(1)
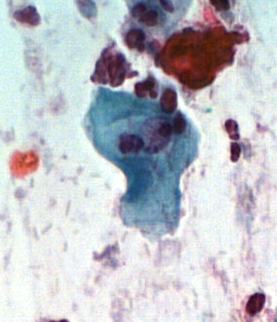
Digitized Pap smear, conventional preparation.
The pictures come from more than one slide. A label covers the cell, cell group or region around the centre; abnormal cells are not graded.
Read as normal, NILM.
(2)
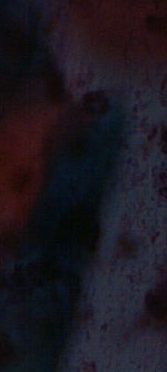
Not suitable for evaluation.
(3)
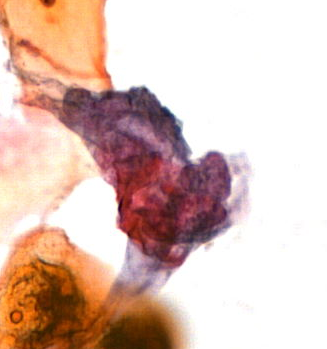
Classified as epithelial cell abnormality.
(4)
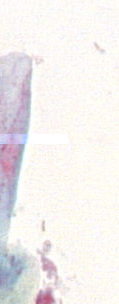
Read as not suitable for evaluation.
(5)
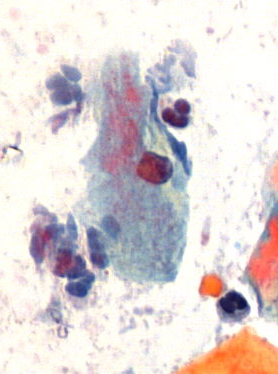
Normal, NILM.
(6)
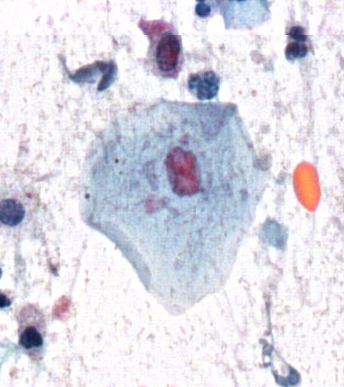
Normal, NILM.
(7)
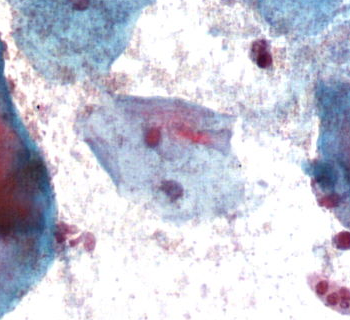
Normal, NILM.
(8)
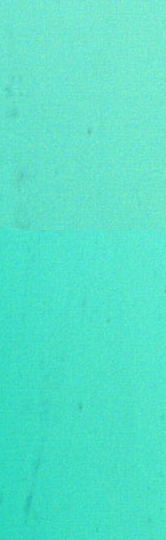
Classified as not suitable for evaluation.